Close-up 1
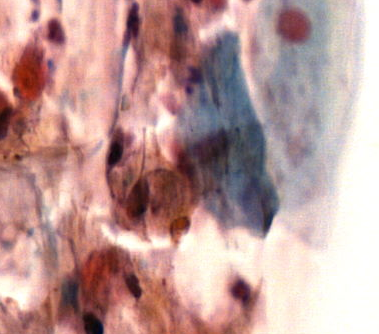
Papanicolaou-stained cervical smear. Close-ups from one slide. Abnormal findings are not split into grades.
Read as no epithelial abnormality (NILM).
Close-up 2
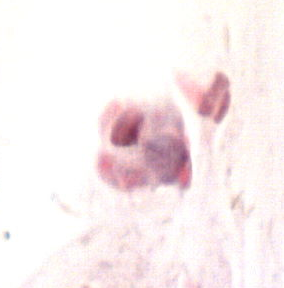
Read as no epithelial abnormality (NILM).
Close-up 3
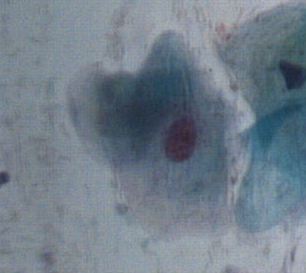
Read as no epithelial abnormality (NILM).
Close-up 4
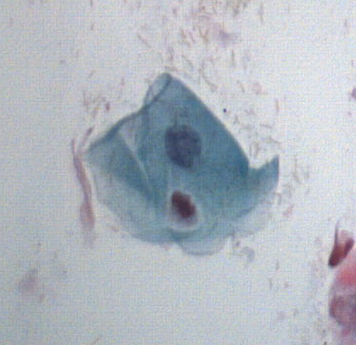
Interpretation: no epithelial abnormality (NILM).